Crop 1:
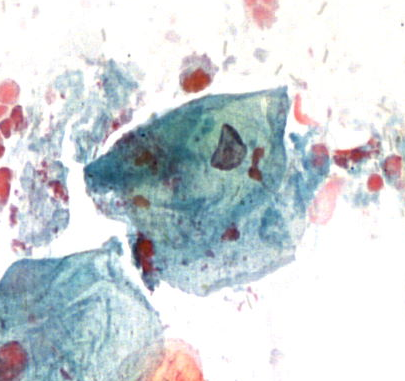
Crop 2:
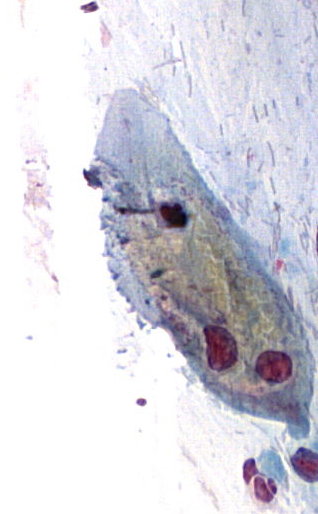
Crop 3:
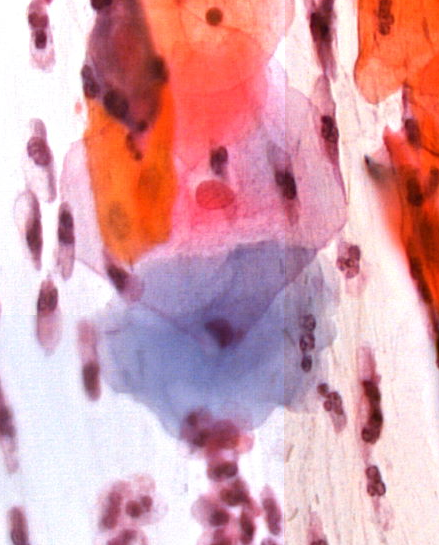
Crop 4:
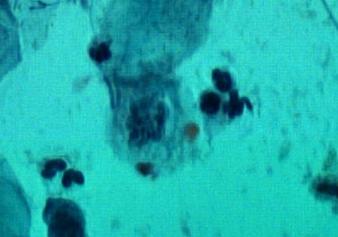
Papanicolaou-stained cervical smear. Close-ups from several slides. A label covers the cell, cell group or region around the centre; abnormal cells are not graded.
{"crop_1": "normal cells (NILM)", "crop_2": "normal cells (NILM)", "crop_3": "normal cells (NILM)", "crop_4": "abnormal cells (epithelial cell abnormality)"}